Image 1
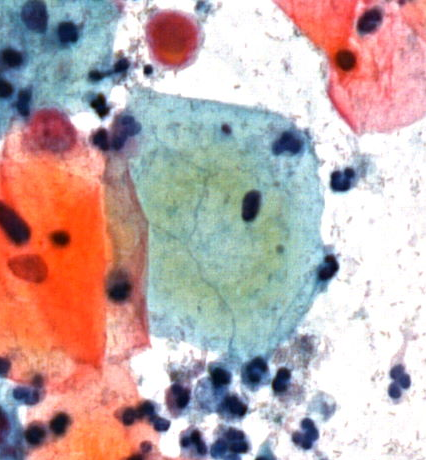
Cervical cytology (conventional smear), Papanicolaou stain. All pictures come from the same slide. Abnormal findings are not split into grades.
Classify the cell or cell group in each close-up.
Interpretation: no epithelial abnormality (NILM).
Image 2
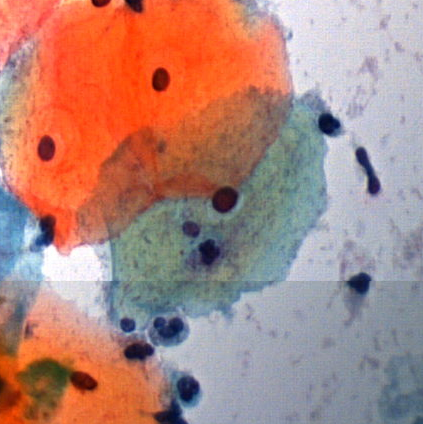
Read as no epithelial abnormality (NILM).